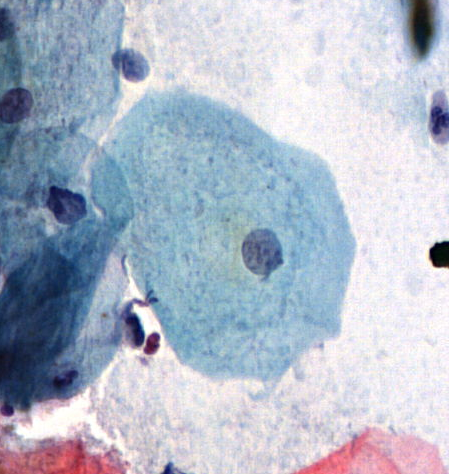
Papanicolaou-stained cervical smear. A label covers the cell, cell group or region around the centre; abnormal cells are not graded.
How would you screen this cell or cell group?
Seen here: no epithelial abnormality (NILM).